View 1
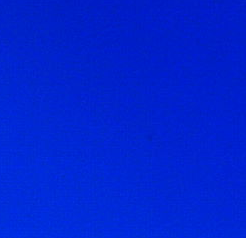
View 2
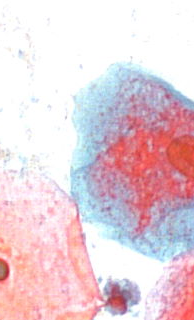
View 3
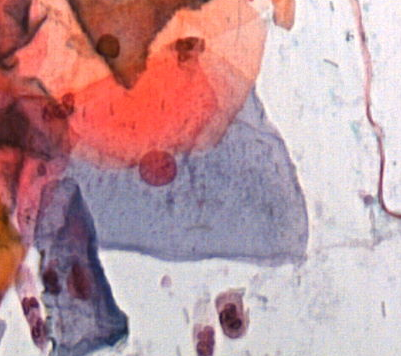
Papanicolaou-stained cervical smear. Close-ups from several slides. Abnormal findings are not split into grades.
View 1: unsuitable for assessment
View 2: unsuitable for assessment
View 3: negative for intraepithelial lesion or malignancy (NILM)